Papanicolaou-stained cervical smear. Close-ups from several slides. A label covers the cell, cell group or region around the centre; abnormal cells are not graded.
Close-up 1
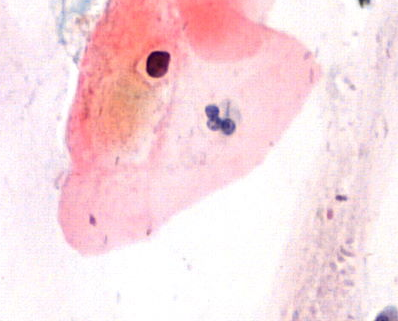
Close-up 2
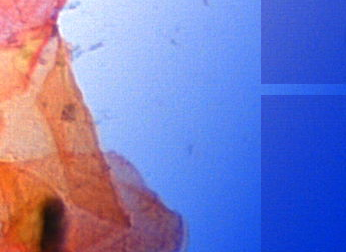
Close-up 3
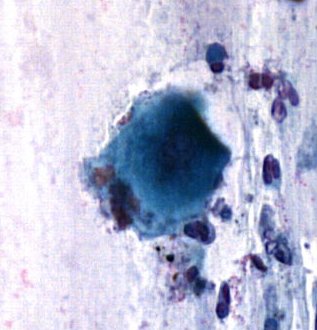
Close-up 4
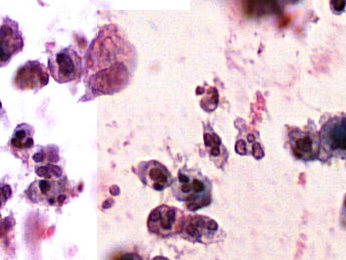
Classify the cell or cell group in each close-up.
Close-up 1: normal, NILM
Close-up 2: not suitable for evaluation
Close-up 3: not suitable for evaluation
Close-up 4: not suitable for evaluation